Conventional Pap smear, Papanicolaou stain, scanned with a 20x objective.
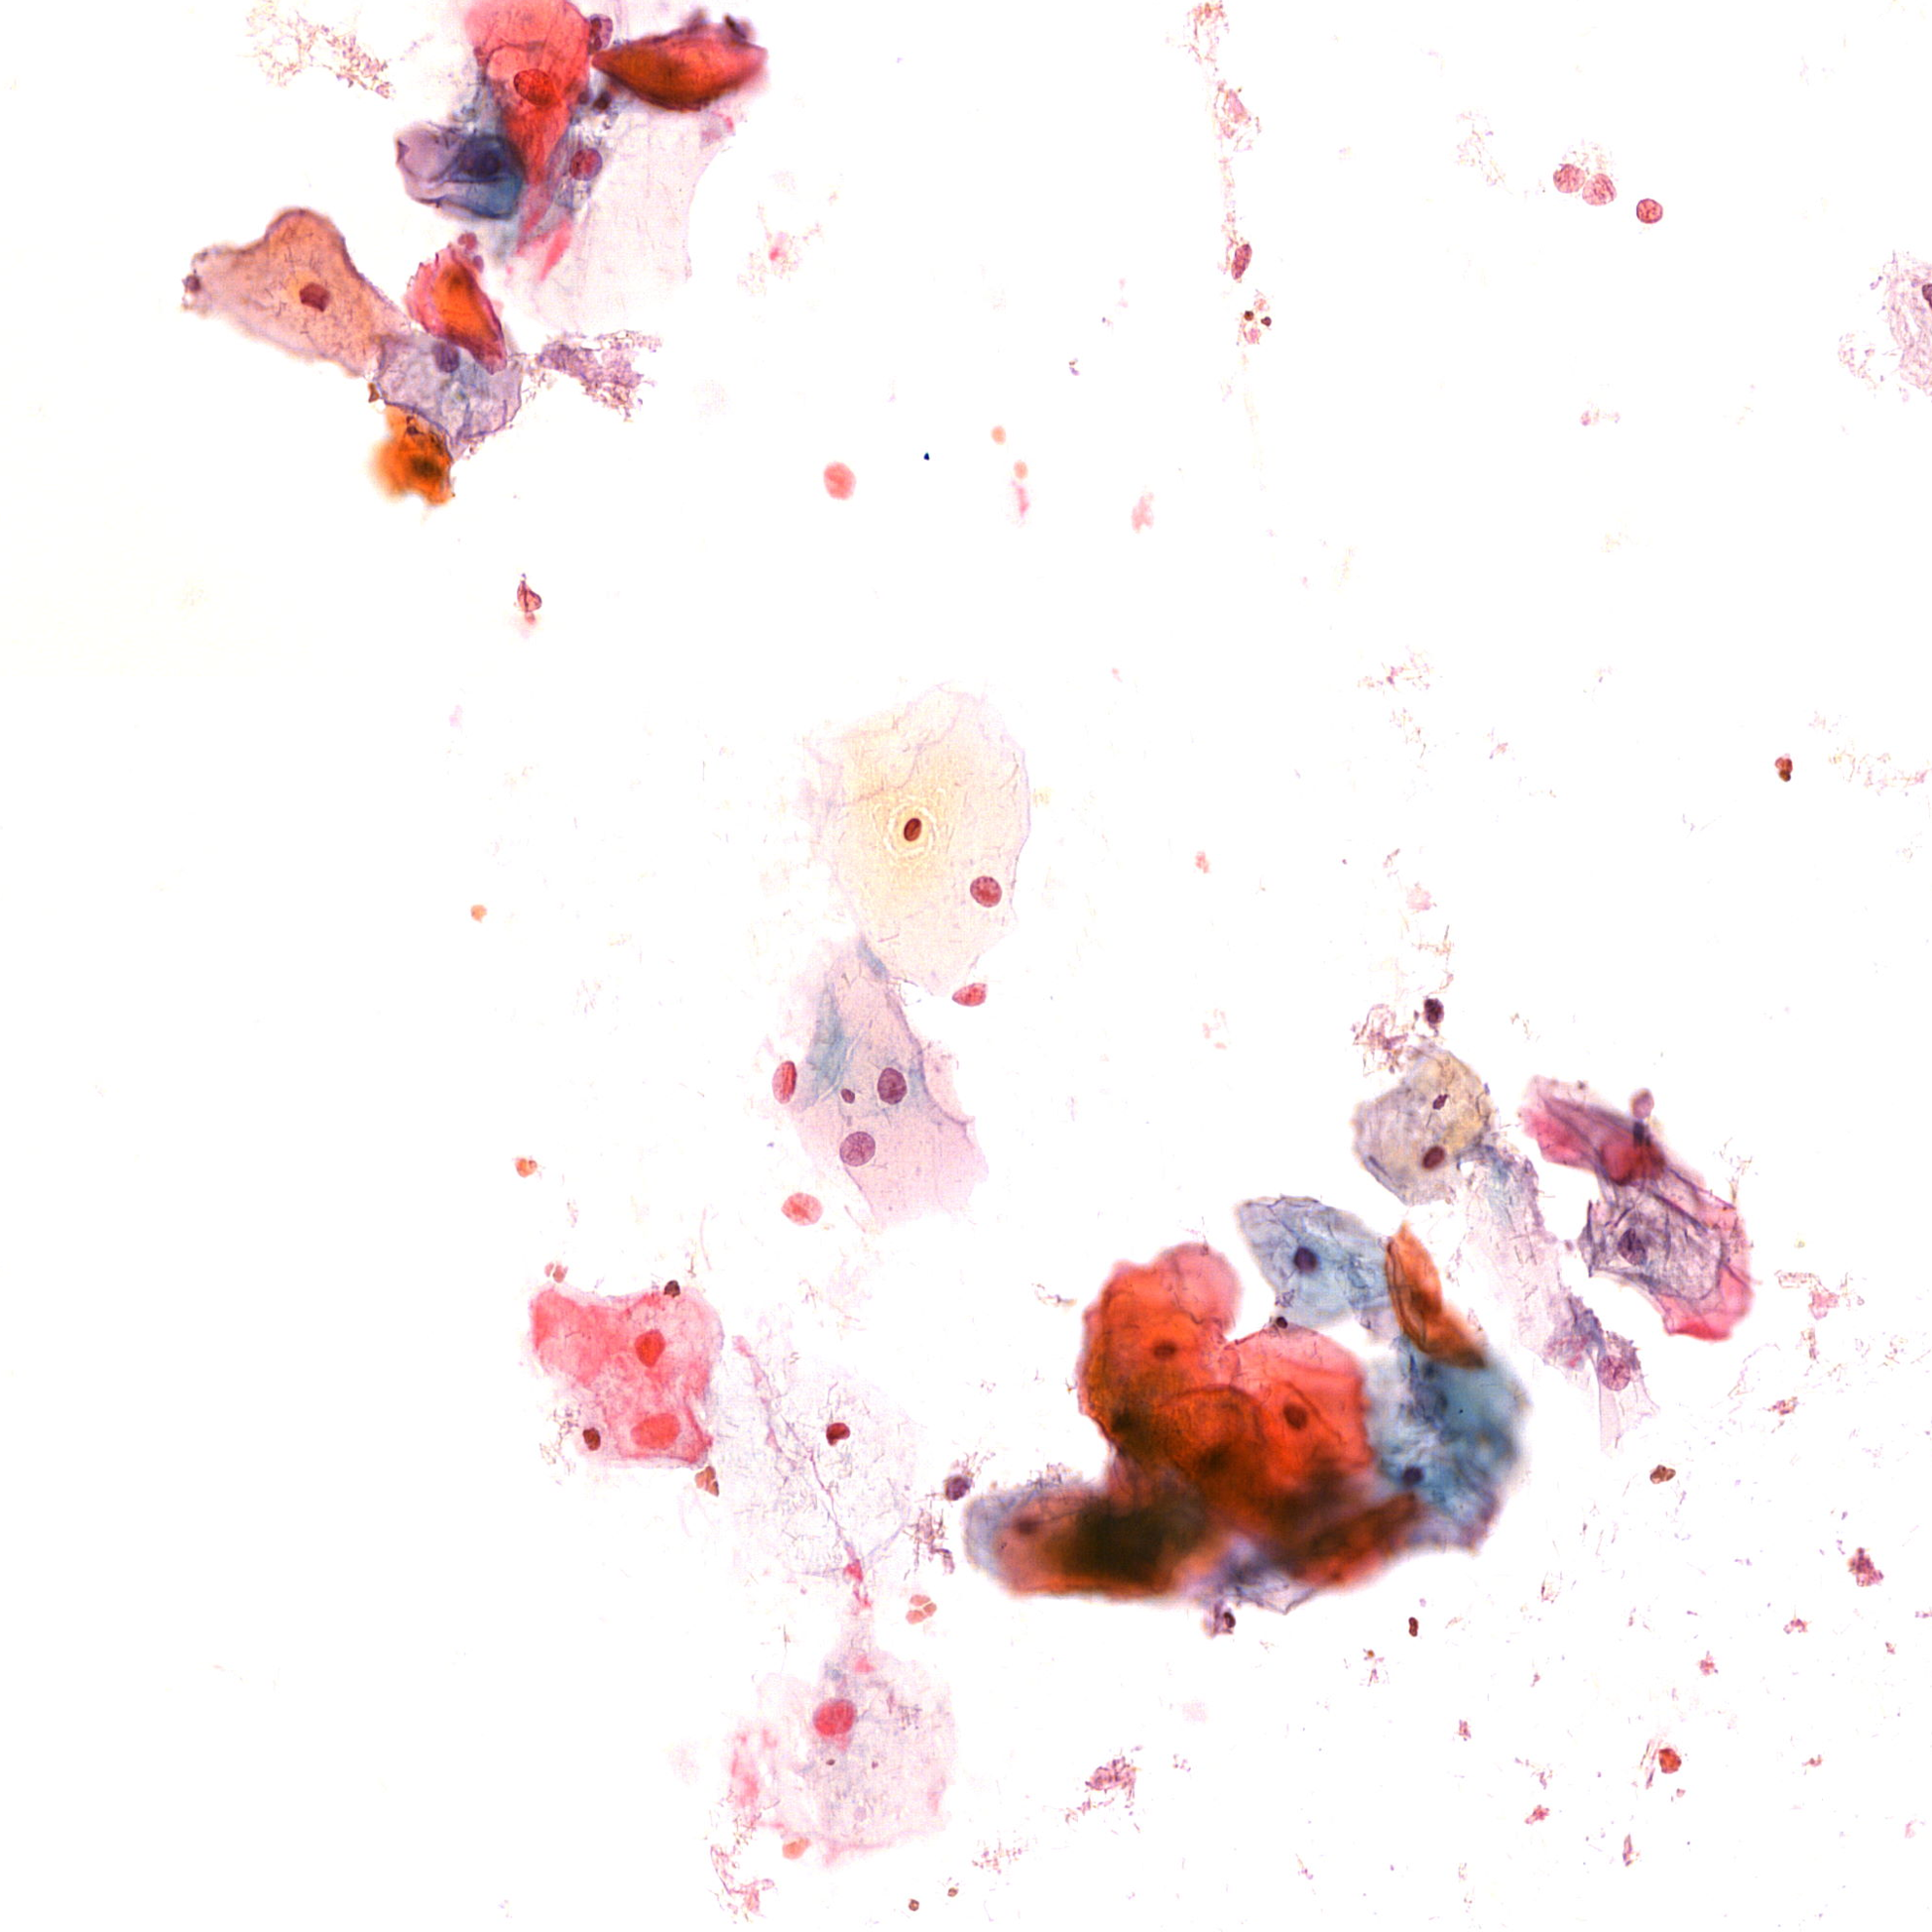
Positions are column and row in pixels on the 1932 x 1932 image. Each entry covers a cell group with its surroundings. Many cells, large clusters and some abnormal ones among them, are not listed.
1. Normal, NILM: column 889, row 1098
2. Normal, NILM: column 1425, row 1129
3. Normal, NILM: column 643, row 1346